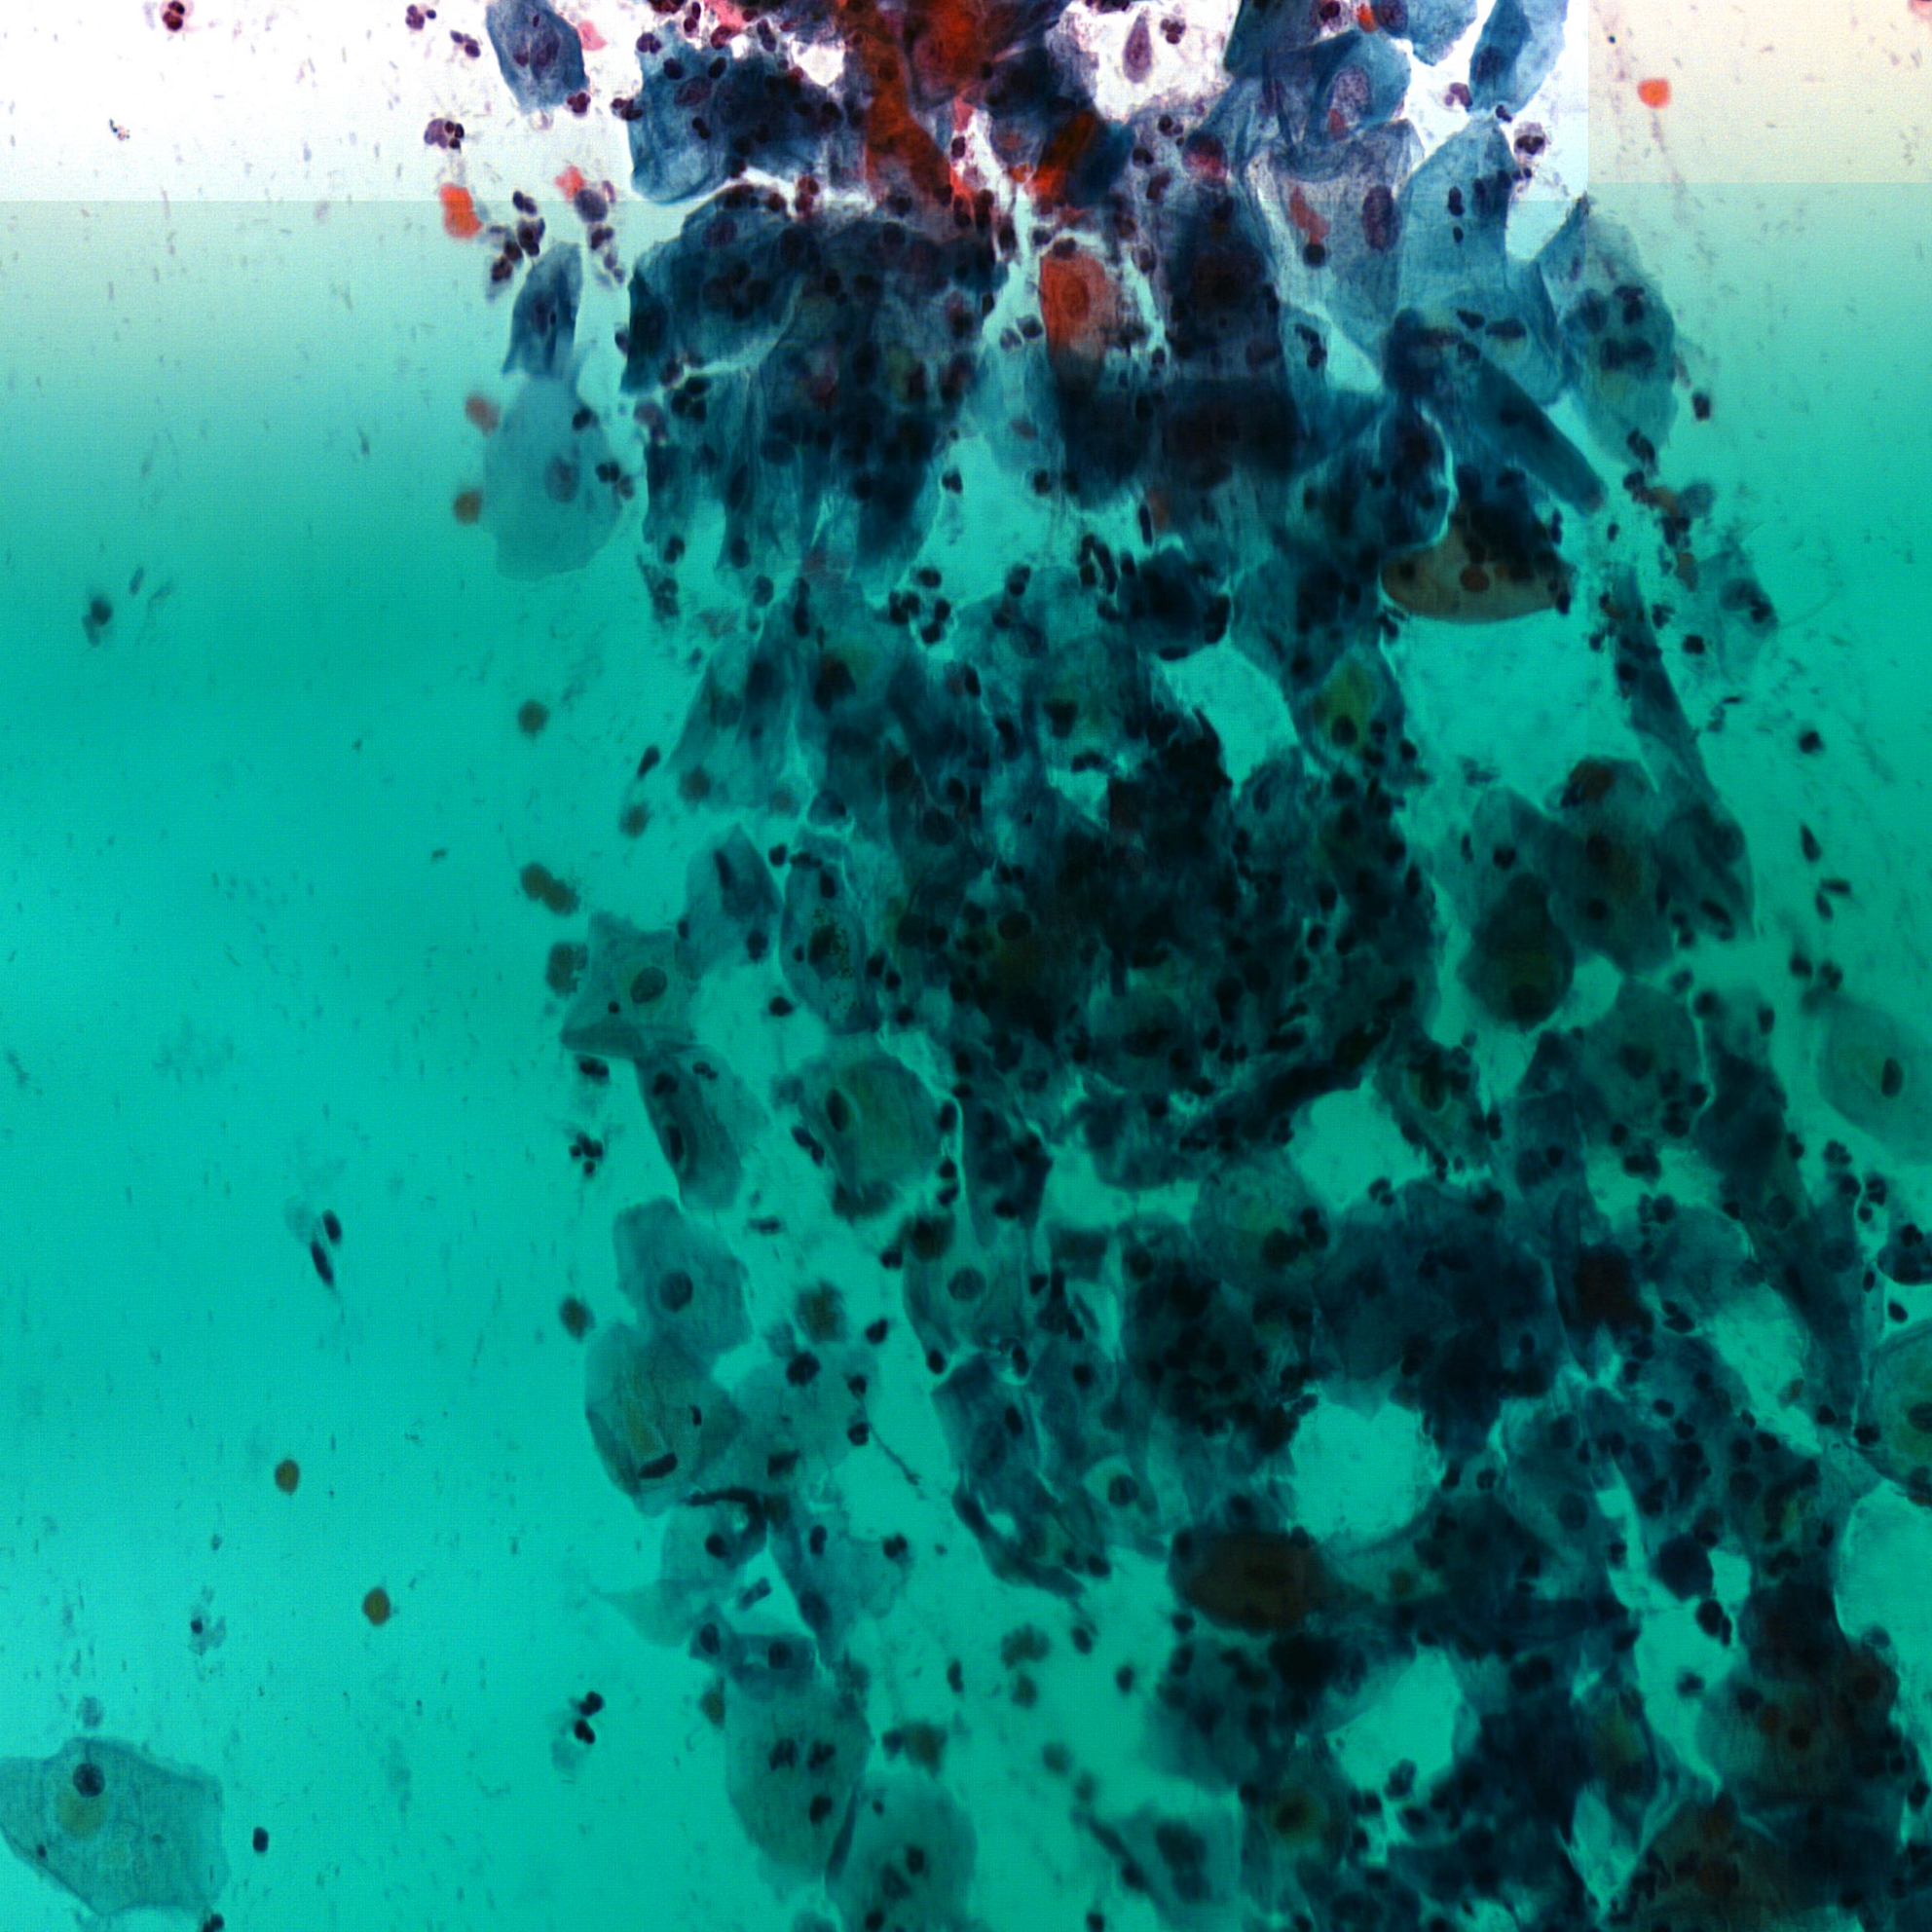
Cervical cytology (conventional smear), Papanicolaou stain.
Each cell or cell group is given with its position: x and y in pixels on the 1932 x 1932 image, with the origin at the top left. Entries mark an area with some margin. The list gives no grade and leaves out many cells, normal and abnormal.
1. Abnormal cells (epithelial cell abnormality): x=1433, y=19
2. Normal cells (NILM): x=539, y=47
3. Normal cells (NILM): x=1522, y=51
4. Abnormal cells (epithelial cell abnormality): x=1320, y=106
5. Abnormal cells (epithelial cell abnormality): x=1464, y=201